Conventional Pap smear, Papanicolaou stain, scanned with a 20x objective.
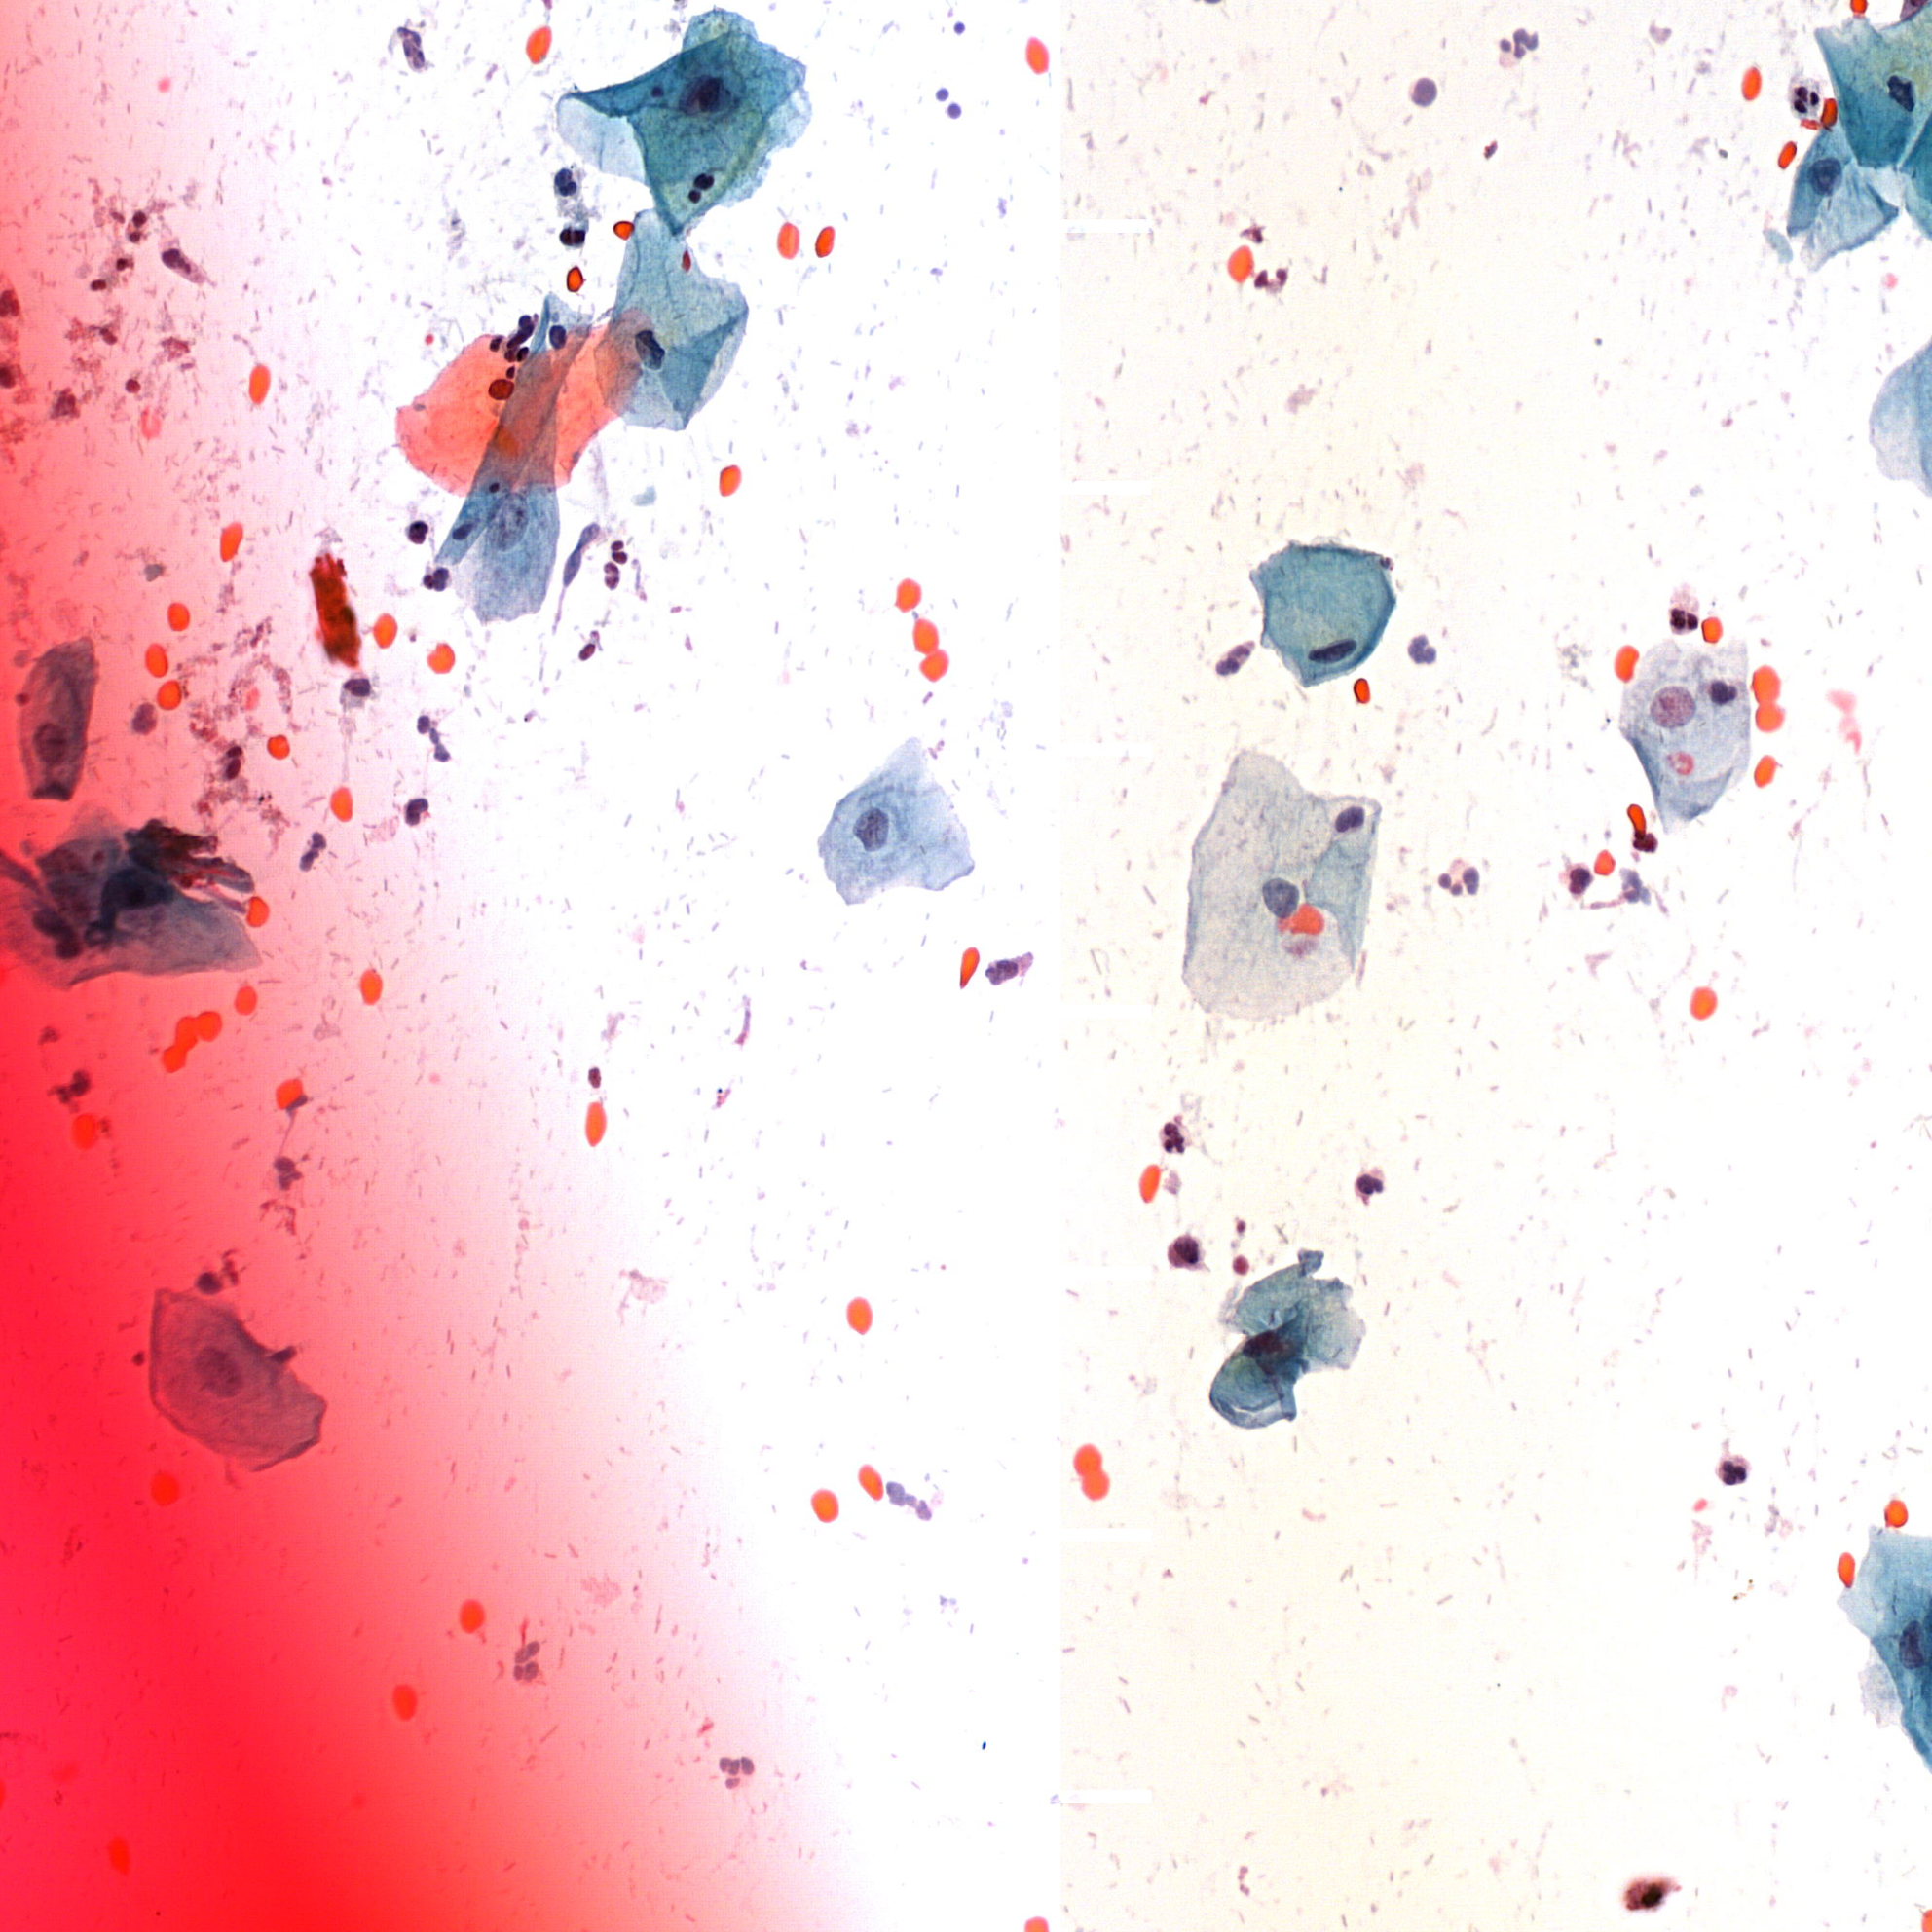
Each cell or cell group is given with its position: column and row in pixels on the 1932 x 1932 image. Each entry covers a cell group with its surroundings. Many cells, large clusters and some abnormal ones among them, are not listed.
- column 1865, row 170: normal cells (NILM)
- column 1326, row 612: normal cells (NILM)
- column 1689, row 741: abnormal epithelial cells
- column 897, row 827: abnormal epithelial cells
- column 1282, row 852: normal cells (NILM)
- column 1287, row 1346: normal cells (NILM)
- column 265, row 1401: abnormal epithelial cells
- column 1897, row 1640: abnormal epithelial cells